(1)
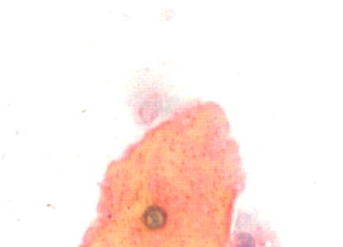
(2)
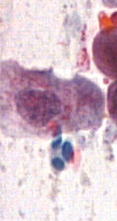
Conventional Pap smear, Papanicolaou stain, scanned with a 20x objective.
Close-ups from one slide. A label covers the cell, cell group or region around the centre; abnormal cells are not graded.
Image 1: negative for intraepithelial lesion or malignancy (NILM)
Image 2: epithelial cell abnormality